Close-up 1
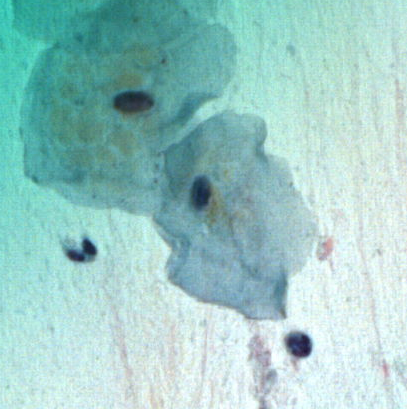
Digitized Pap smear, conventional preparation.
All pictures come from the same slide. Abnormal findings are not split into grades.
Screening result: normal, NILM
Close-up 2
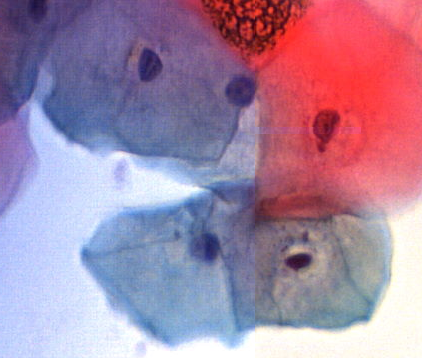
Screening result: normal, NILM
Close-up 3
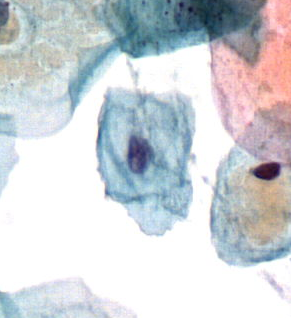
Screening result: normal, NILM
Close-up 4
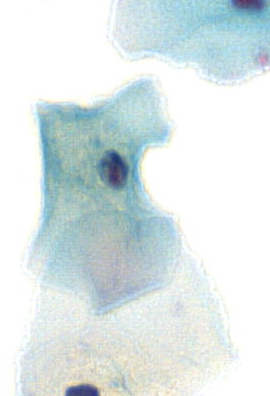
Screening result: unsuitable for assessment
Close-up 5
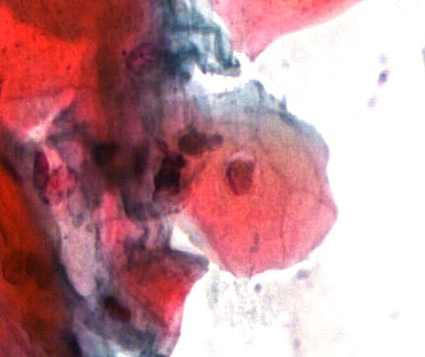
Screening result: normal, NILM
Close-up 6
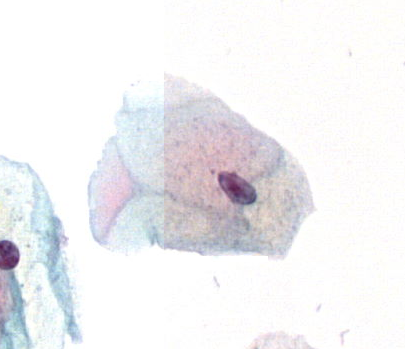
Screening result: normal, NILM
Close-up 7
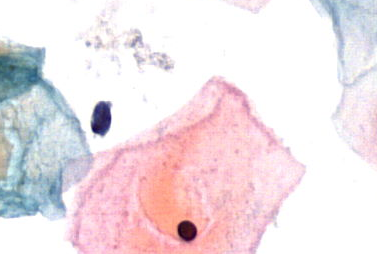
Screening result: normal, NILM
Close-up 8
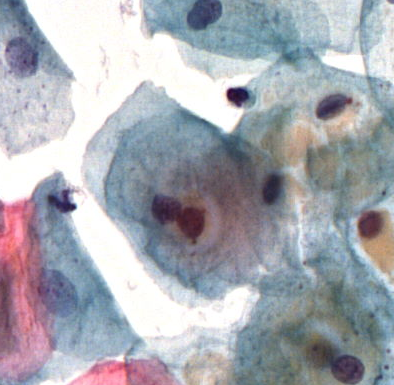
Screening result: normal, NILM